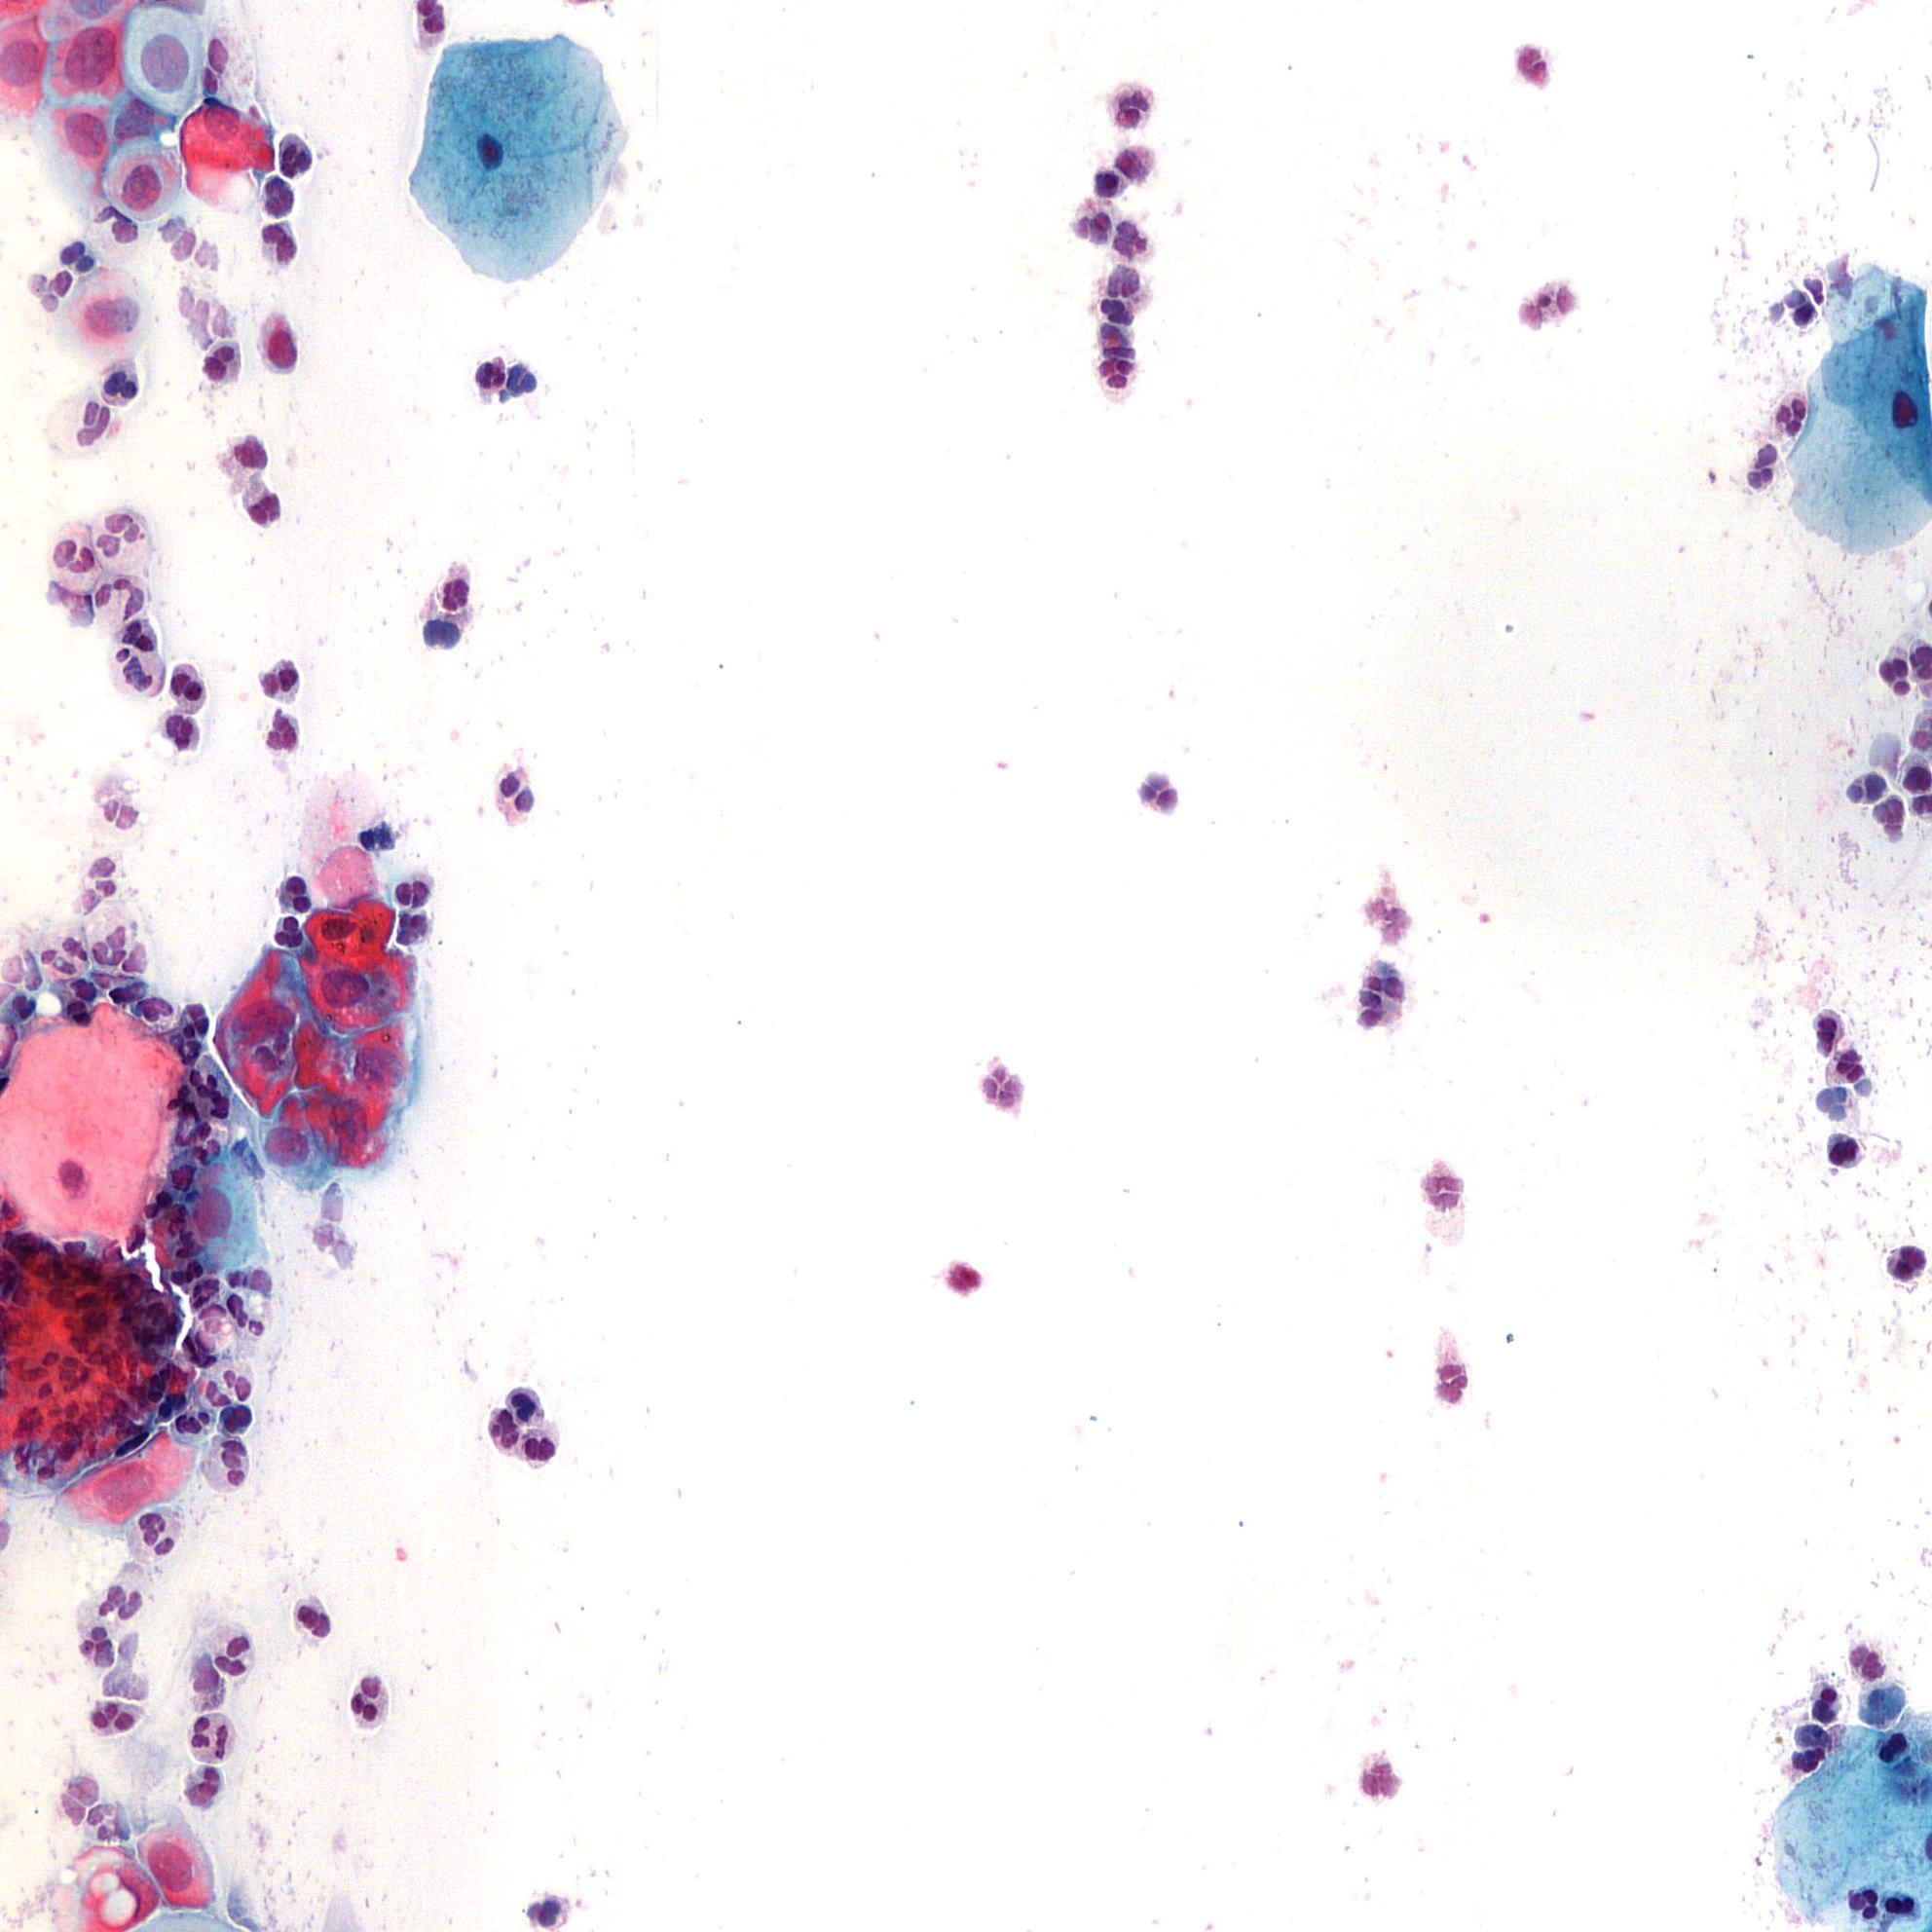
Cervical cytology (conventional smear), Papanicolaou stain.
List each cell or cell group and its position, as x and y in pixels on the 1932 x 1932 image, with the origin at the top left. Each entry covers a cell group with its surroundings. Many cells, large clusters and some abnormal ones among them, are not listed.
Normal cells (NILM) at x=512, y=184
Normal cells (NILM) at x=1859, y=419
Abnormal cells (epithelial cell abnormality) at x=305, y=940
Abnormal cells (epithelial cell abnormality) at x=325, y=1112
Abnormal cells (epithelial cell abnormality) at x=175, y=1155